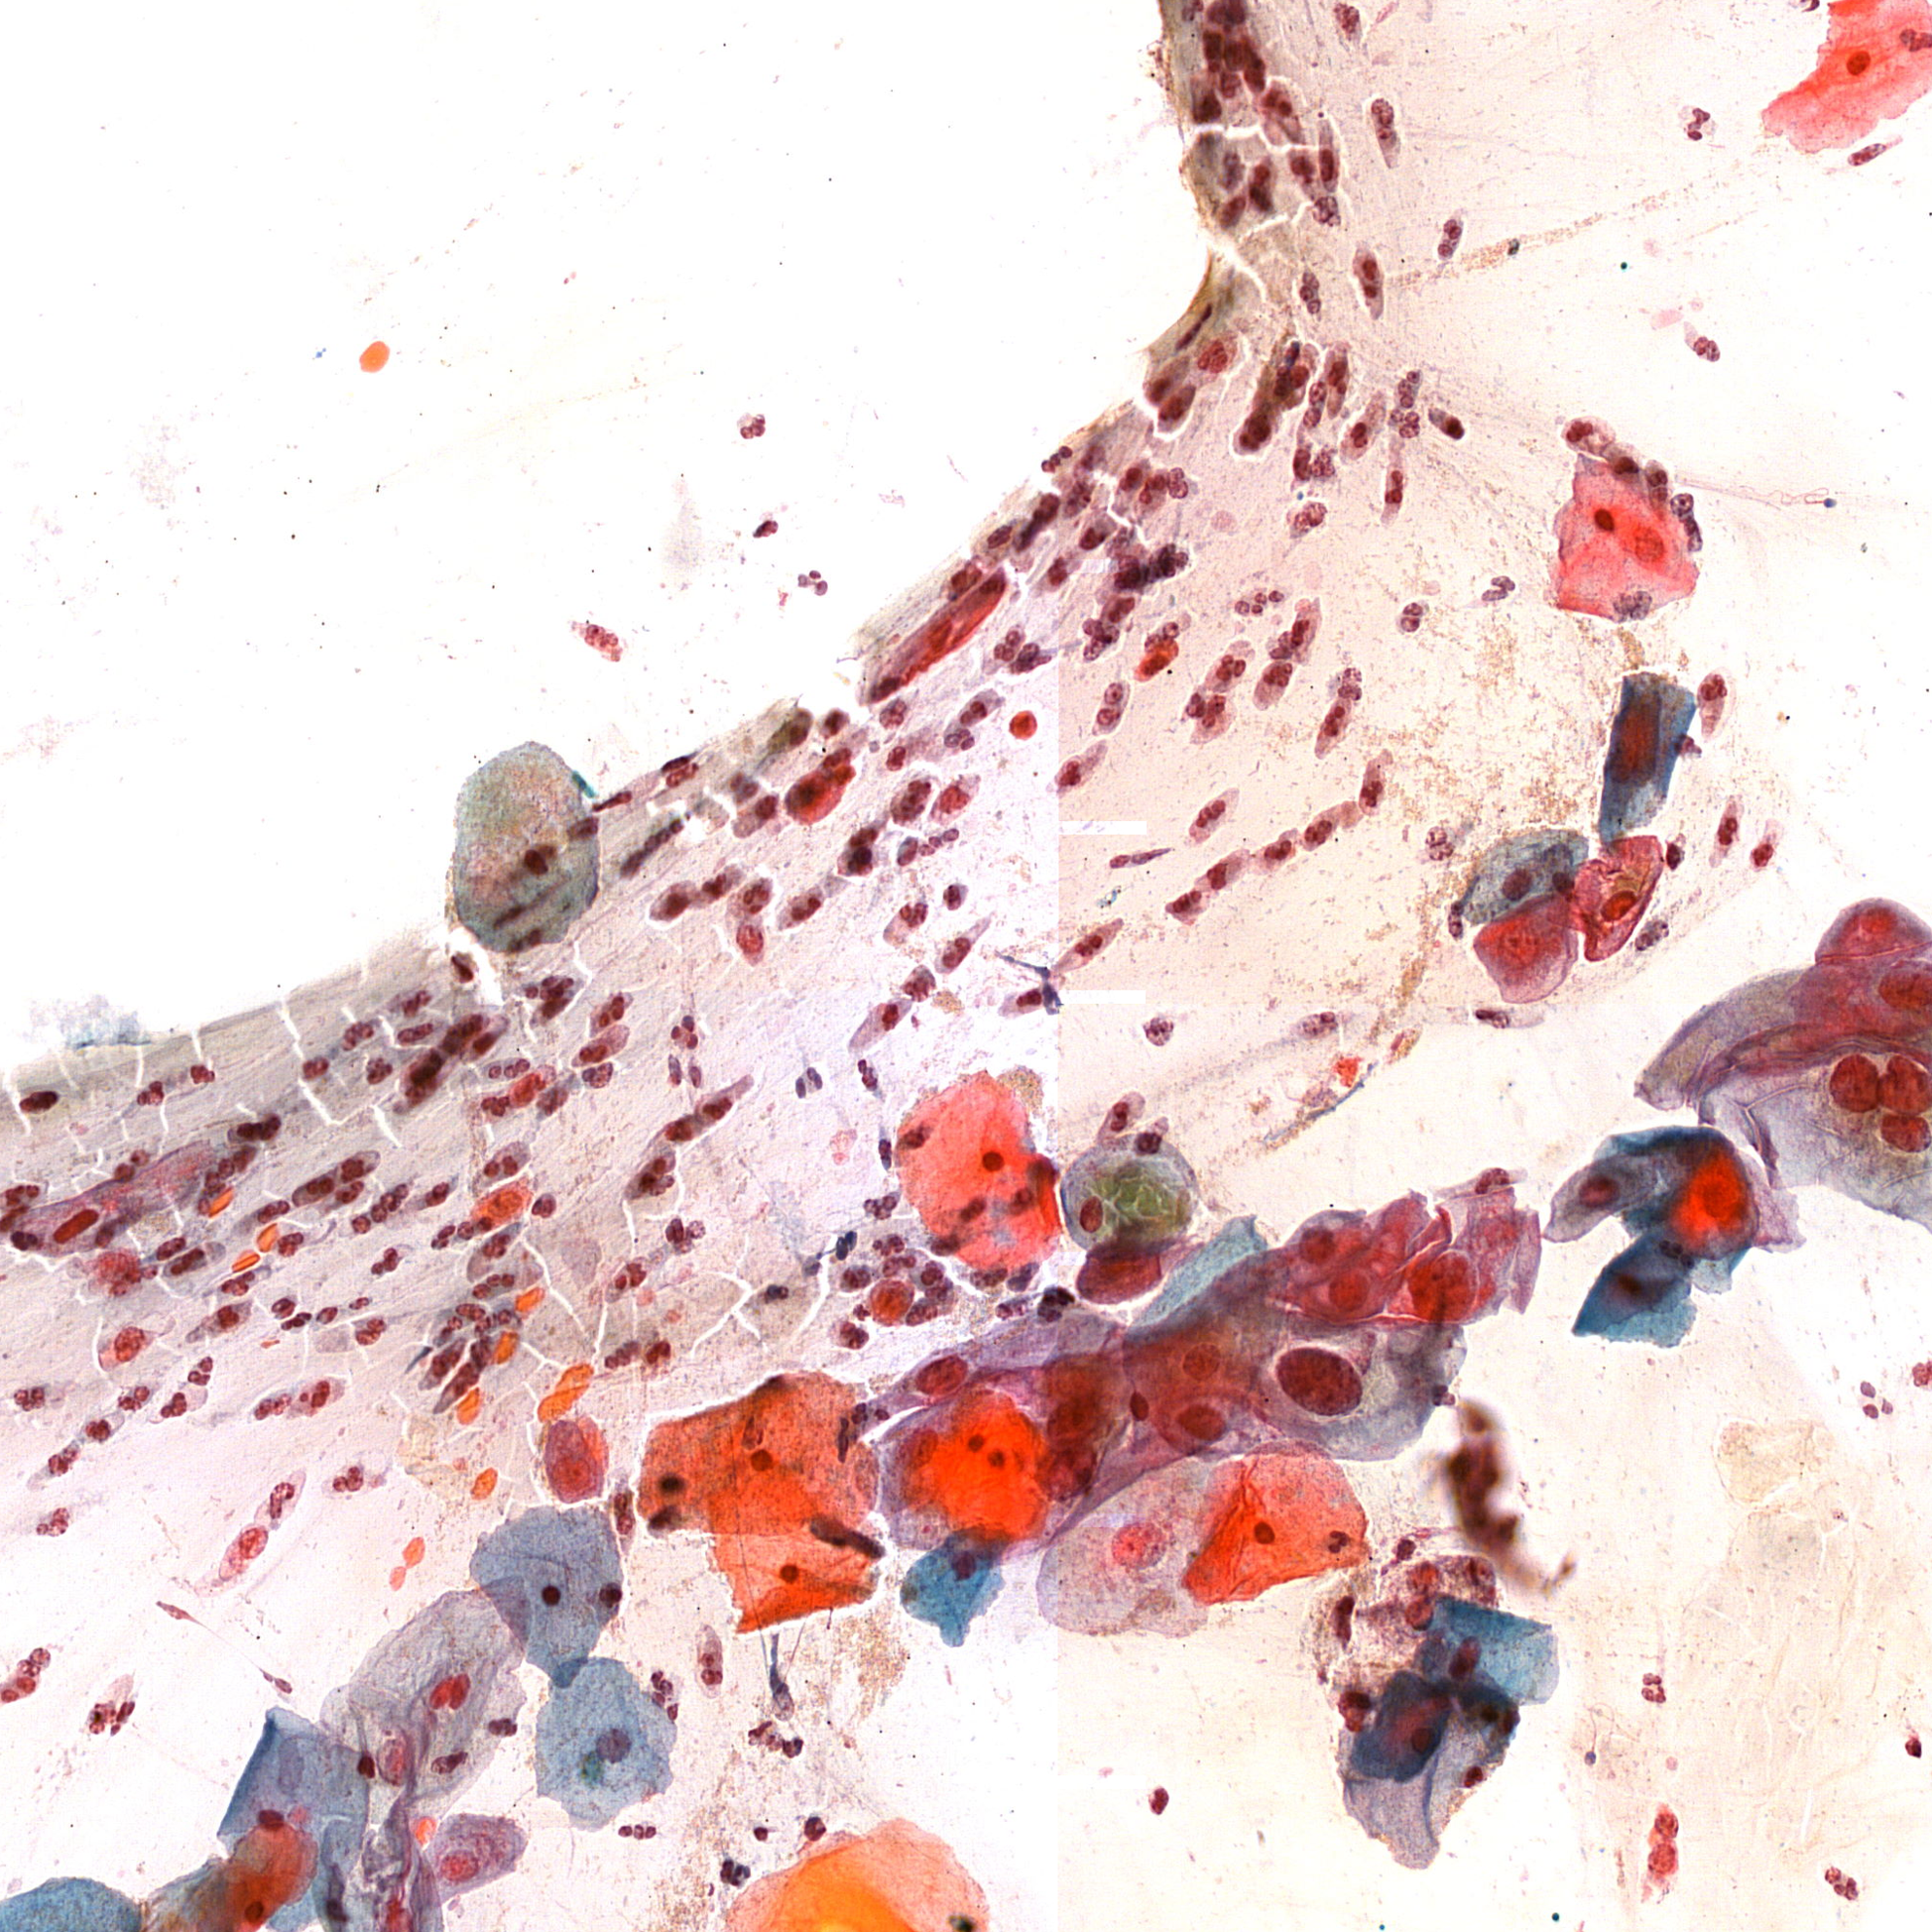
Cervical cytology (conventional smear), Papanicolaou stain.
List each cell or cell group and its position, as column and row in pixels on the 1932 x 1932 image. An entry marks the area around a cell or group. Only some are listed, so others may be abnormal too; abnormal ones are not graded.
Abnormal epithelial cells: column 1410, row 1271; column 1250, row 1536
Normal, NILM: column 1876, row 65; column 1630, row 517; column 1562, row 881; column 1542, row 967; column 979, row 1176; column 952, row 1592; column 611, row 1721